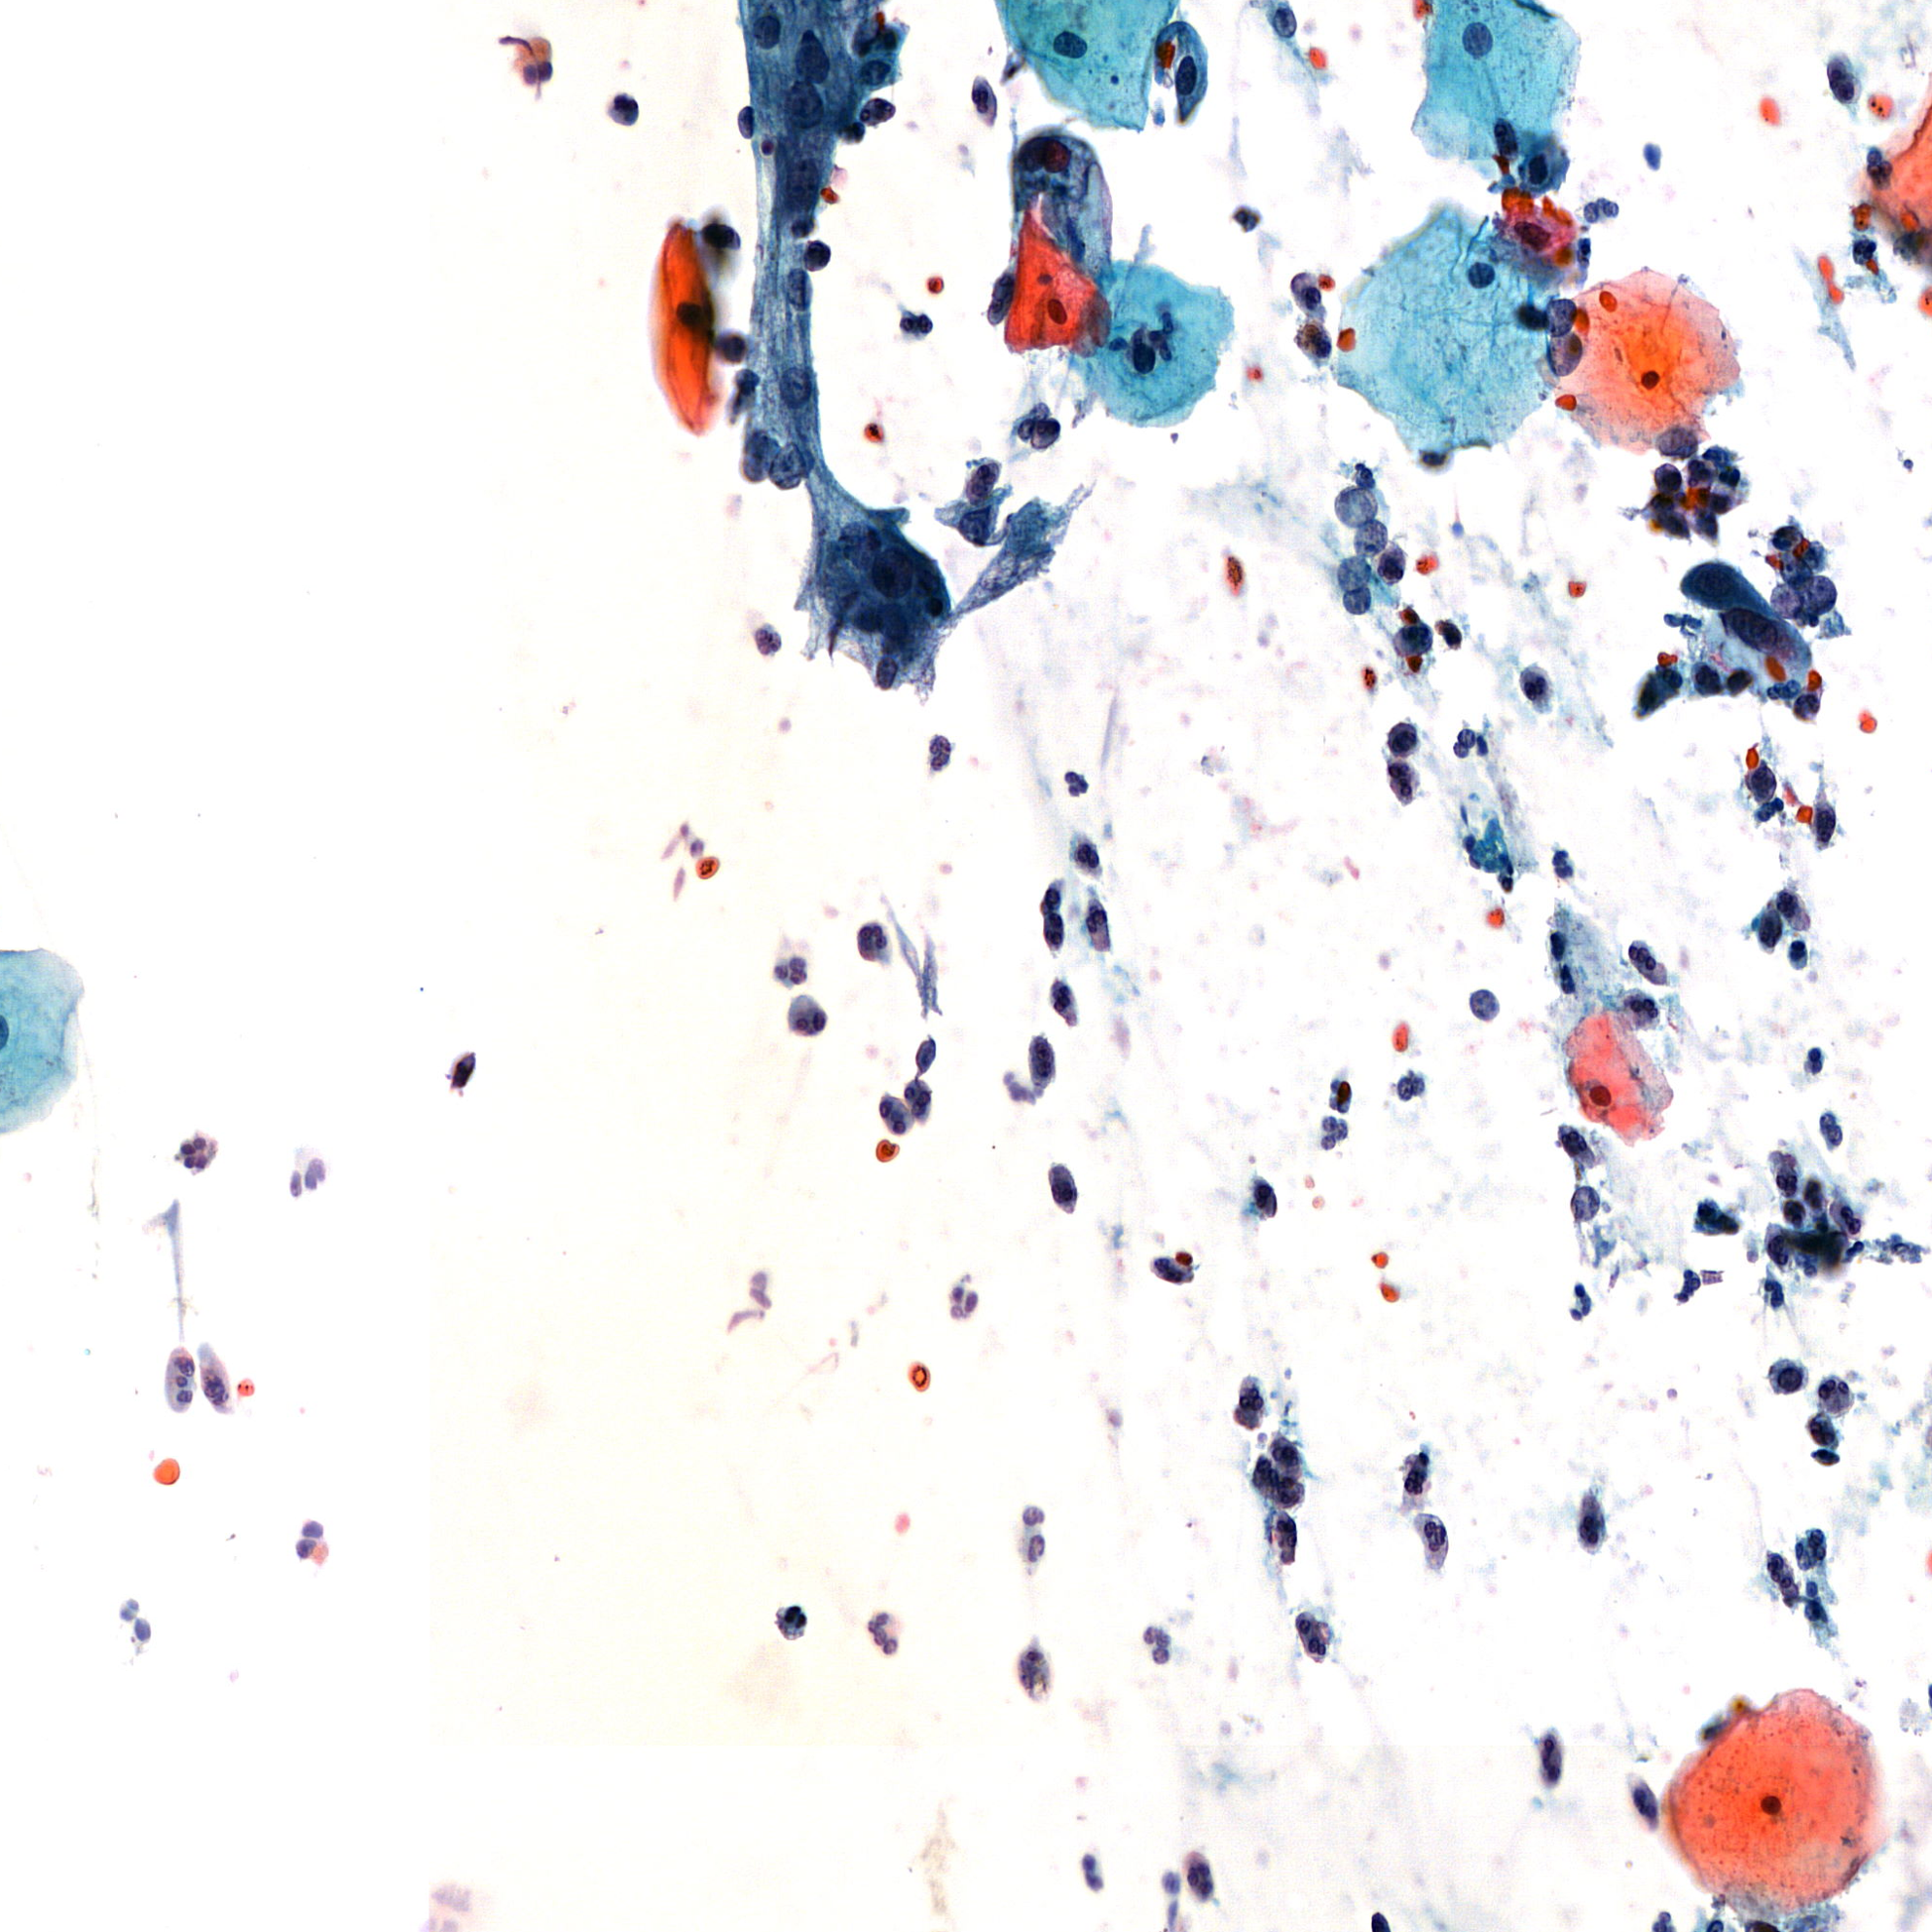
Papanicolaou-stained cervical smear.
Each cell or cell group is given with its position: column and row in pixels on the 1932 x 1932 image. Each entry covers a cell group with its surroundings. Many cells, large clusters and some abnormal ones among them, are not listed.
1. Normal cells (NILM): column 1099, row 59
2. Normal cells (NILM): column 815, row 87
3. Normal cells (NILM): column 1496, row 114
4. Normal cells (NILM): column 1118, row 333
5. Abnormal epithelial cells: column 873, row 607
6. Normal cells (NILM): column 1614, row 1057
7. Normal cells (NILM): column 1750, row 1783